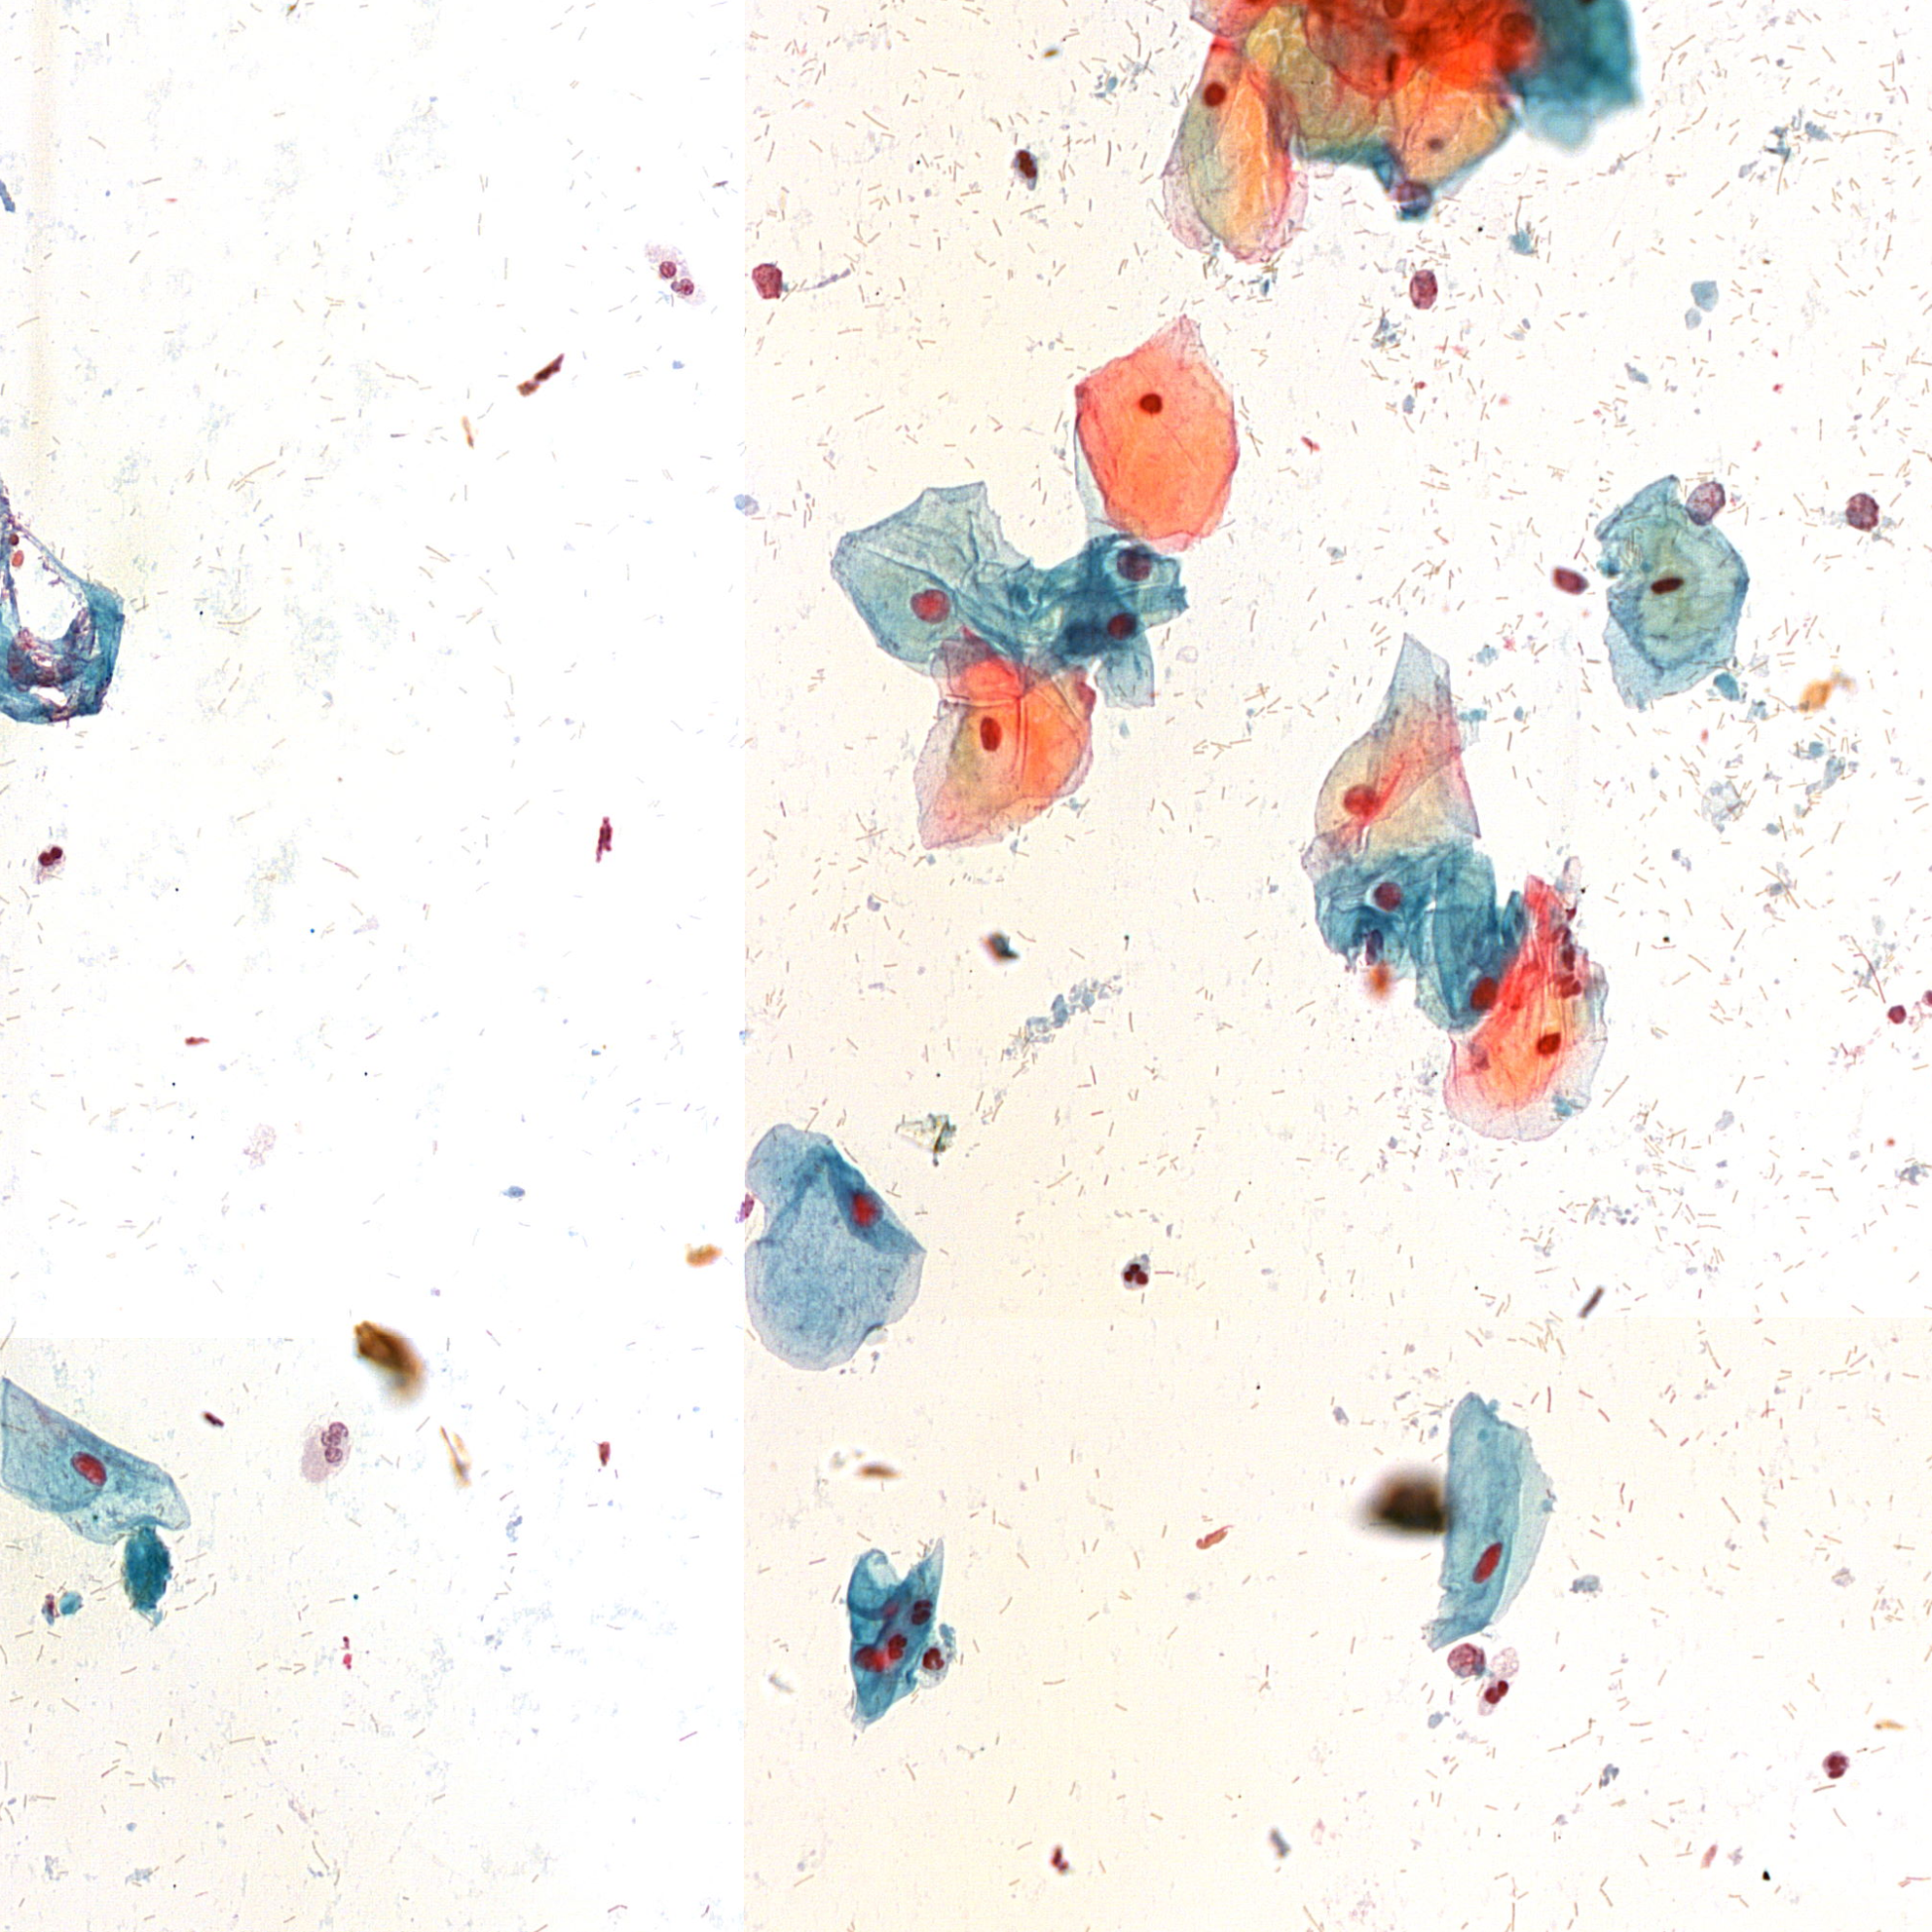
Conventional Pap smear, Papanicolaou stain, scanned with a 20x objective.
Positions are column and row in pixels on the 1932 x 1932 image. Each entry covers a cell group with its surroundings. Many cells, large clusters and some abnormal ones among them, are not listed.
Normal cells (NILM): column 1161, row 438; column 1669, row 589; column 831, row 1238